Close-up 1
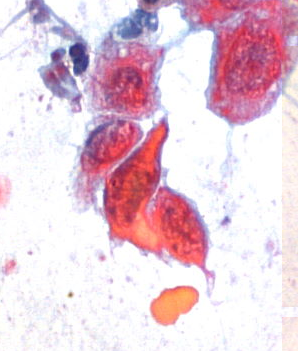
Cervical cytology (conventional smear), Papanicolaou stain.
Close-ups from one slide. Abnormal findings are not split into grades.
{"screening_result": "abnormal cells (epithelial cell abnormality)"}
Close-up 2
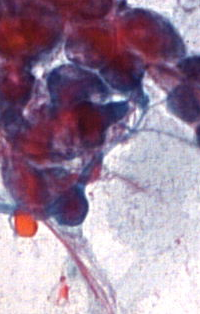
{"screening_result": "abnormal cells (epithelial cell abnormality)"}
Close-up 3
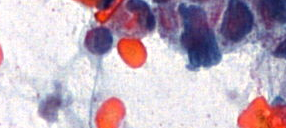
{"screening_result": "abnormal cells (epithelial cell abnormality)"}
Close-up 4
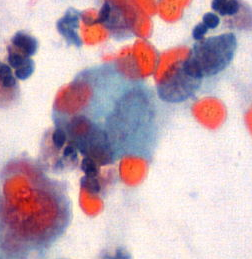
{"screening_result": "abnormal cells (epithelial cell abnormality)"}
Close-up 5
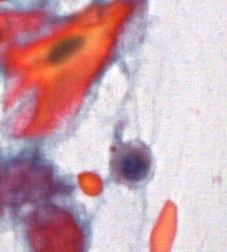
{"screening_result": "abnormal cells (epithelial cell abnormality)"}
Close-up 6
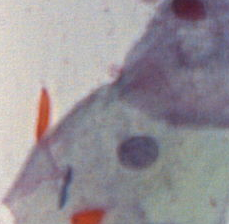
{"screening_result": "normal cells (NILM)"}
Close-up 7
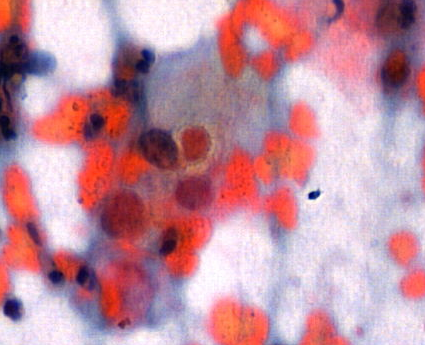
{"screening_result": "abnormal cells (epithelial cell abnormality)"}
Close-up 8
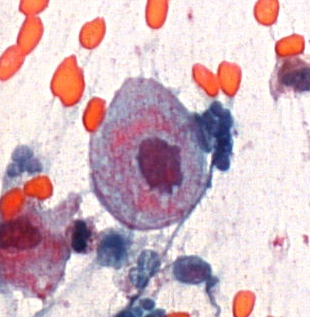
{"screening_result": "abnormal cells (epithelial cell abnormality)"}